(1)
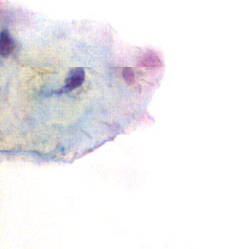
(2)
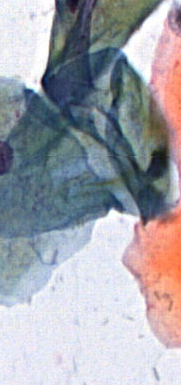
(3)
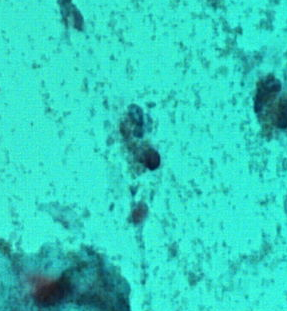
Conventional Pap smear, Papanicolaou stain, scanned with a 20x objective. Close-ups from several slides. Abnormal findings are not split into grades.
Image 1: normal cells (NILM)
Image 2: unsuitable for assessment
Image 3: unsuitable for assessment